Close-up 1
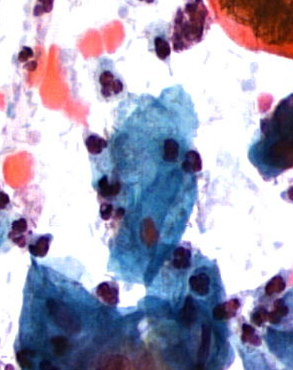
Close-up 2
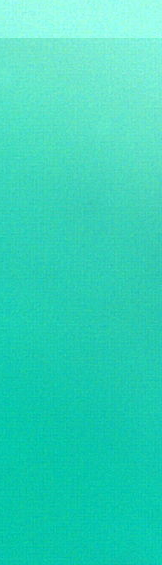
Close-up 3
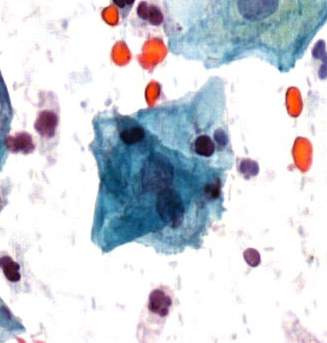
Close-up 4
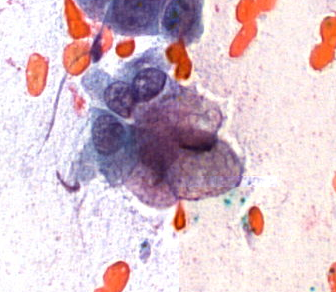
Digitized Pap smear, conventional preparation.
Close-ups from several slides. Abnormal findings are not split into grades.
Close-up 1: negative for intraepithelial lesion or malignancy (NILM)
Close-up 2: unsuitable for assessment
Close-up 3: abnormal cells (epithelial cell abnormality)
Close-up 4: negative for intraepithelial lesion or malignancy (NILM)